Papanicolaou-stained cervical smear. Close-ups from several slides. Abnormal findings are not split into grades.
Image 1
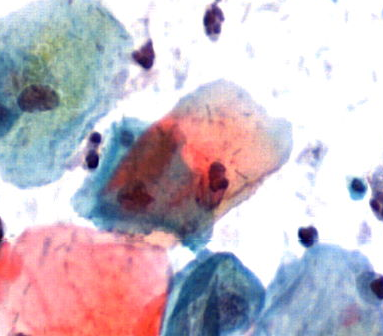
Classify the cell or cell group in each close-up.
Interpretation: no epithelial abnormality (NILM).
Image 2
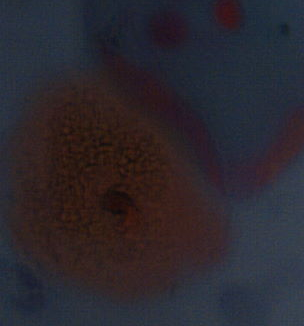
Not interpretable.
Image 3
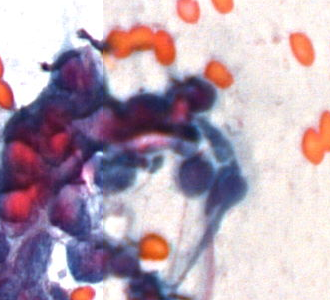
Classified as epithelial cell abnormality.
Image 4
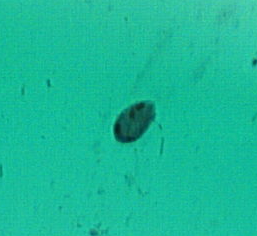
Interpretation: not interpretable.
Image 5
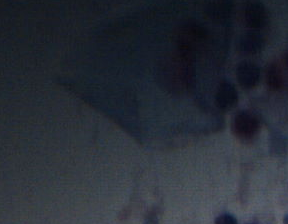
Read as not interpretable.
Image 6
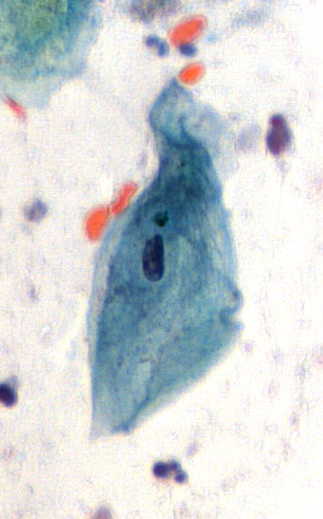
Seen here: no epithelial abnormality (NILM).